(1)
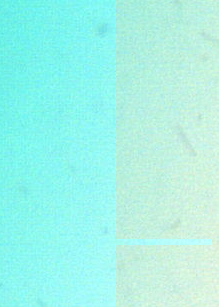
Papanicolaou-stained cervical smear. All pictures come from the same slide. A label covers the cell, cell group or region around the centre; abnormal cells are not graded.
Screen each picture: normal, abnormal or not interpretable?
Classified as unsuitable for assessment.
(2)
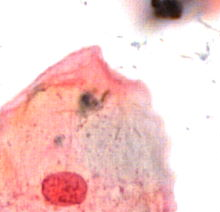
Read as normal, NILM.
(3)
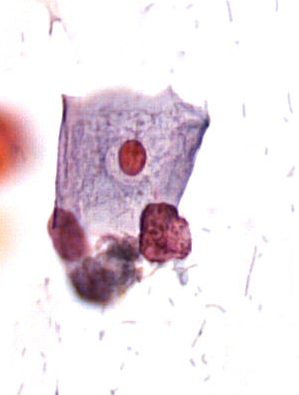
Interpretation: normal, NILM.
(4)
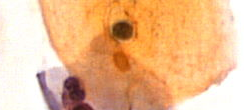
Classified as normal, NILM.
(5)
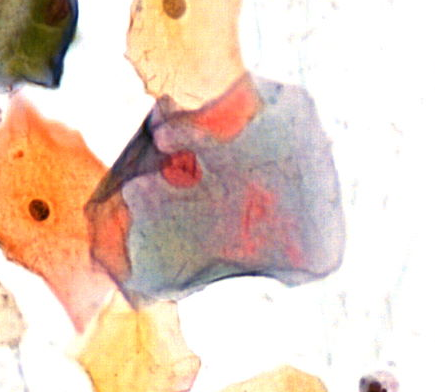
Normal, NILM.
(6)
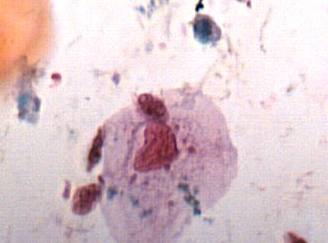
Read as abnormal cells (epithelial cell abnormality).